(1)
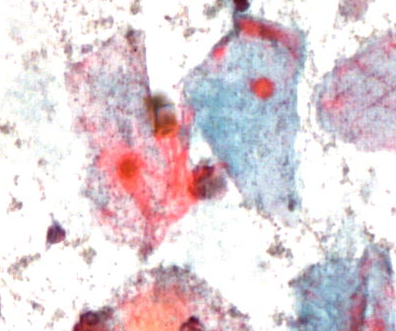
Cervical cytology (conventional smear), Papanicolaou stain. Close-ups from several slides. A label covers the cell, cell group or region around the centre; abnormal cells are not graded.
Interpretation: no epithelial abnormality (NILM).
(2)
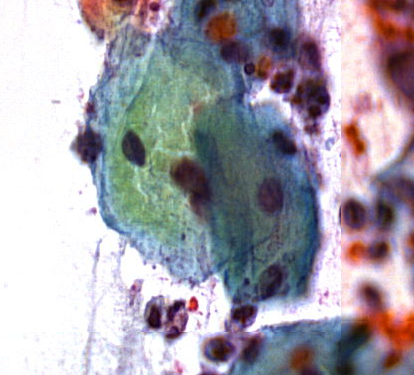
No epithelial abnormality (NILM).
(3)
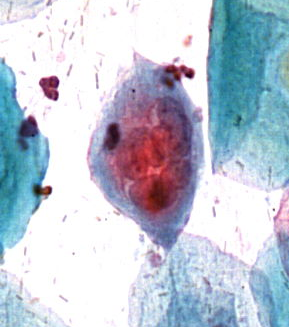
Interpretation: epithelial cell abnormality.